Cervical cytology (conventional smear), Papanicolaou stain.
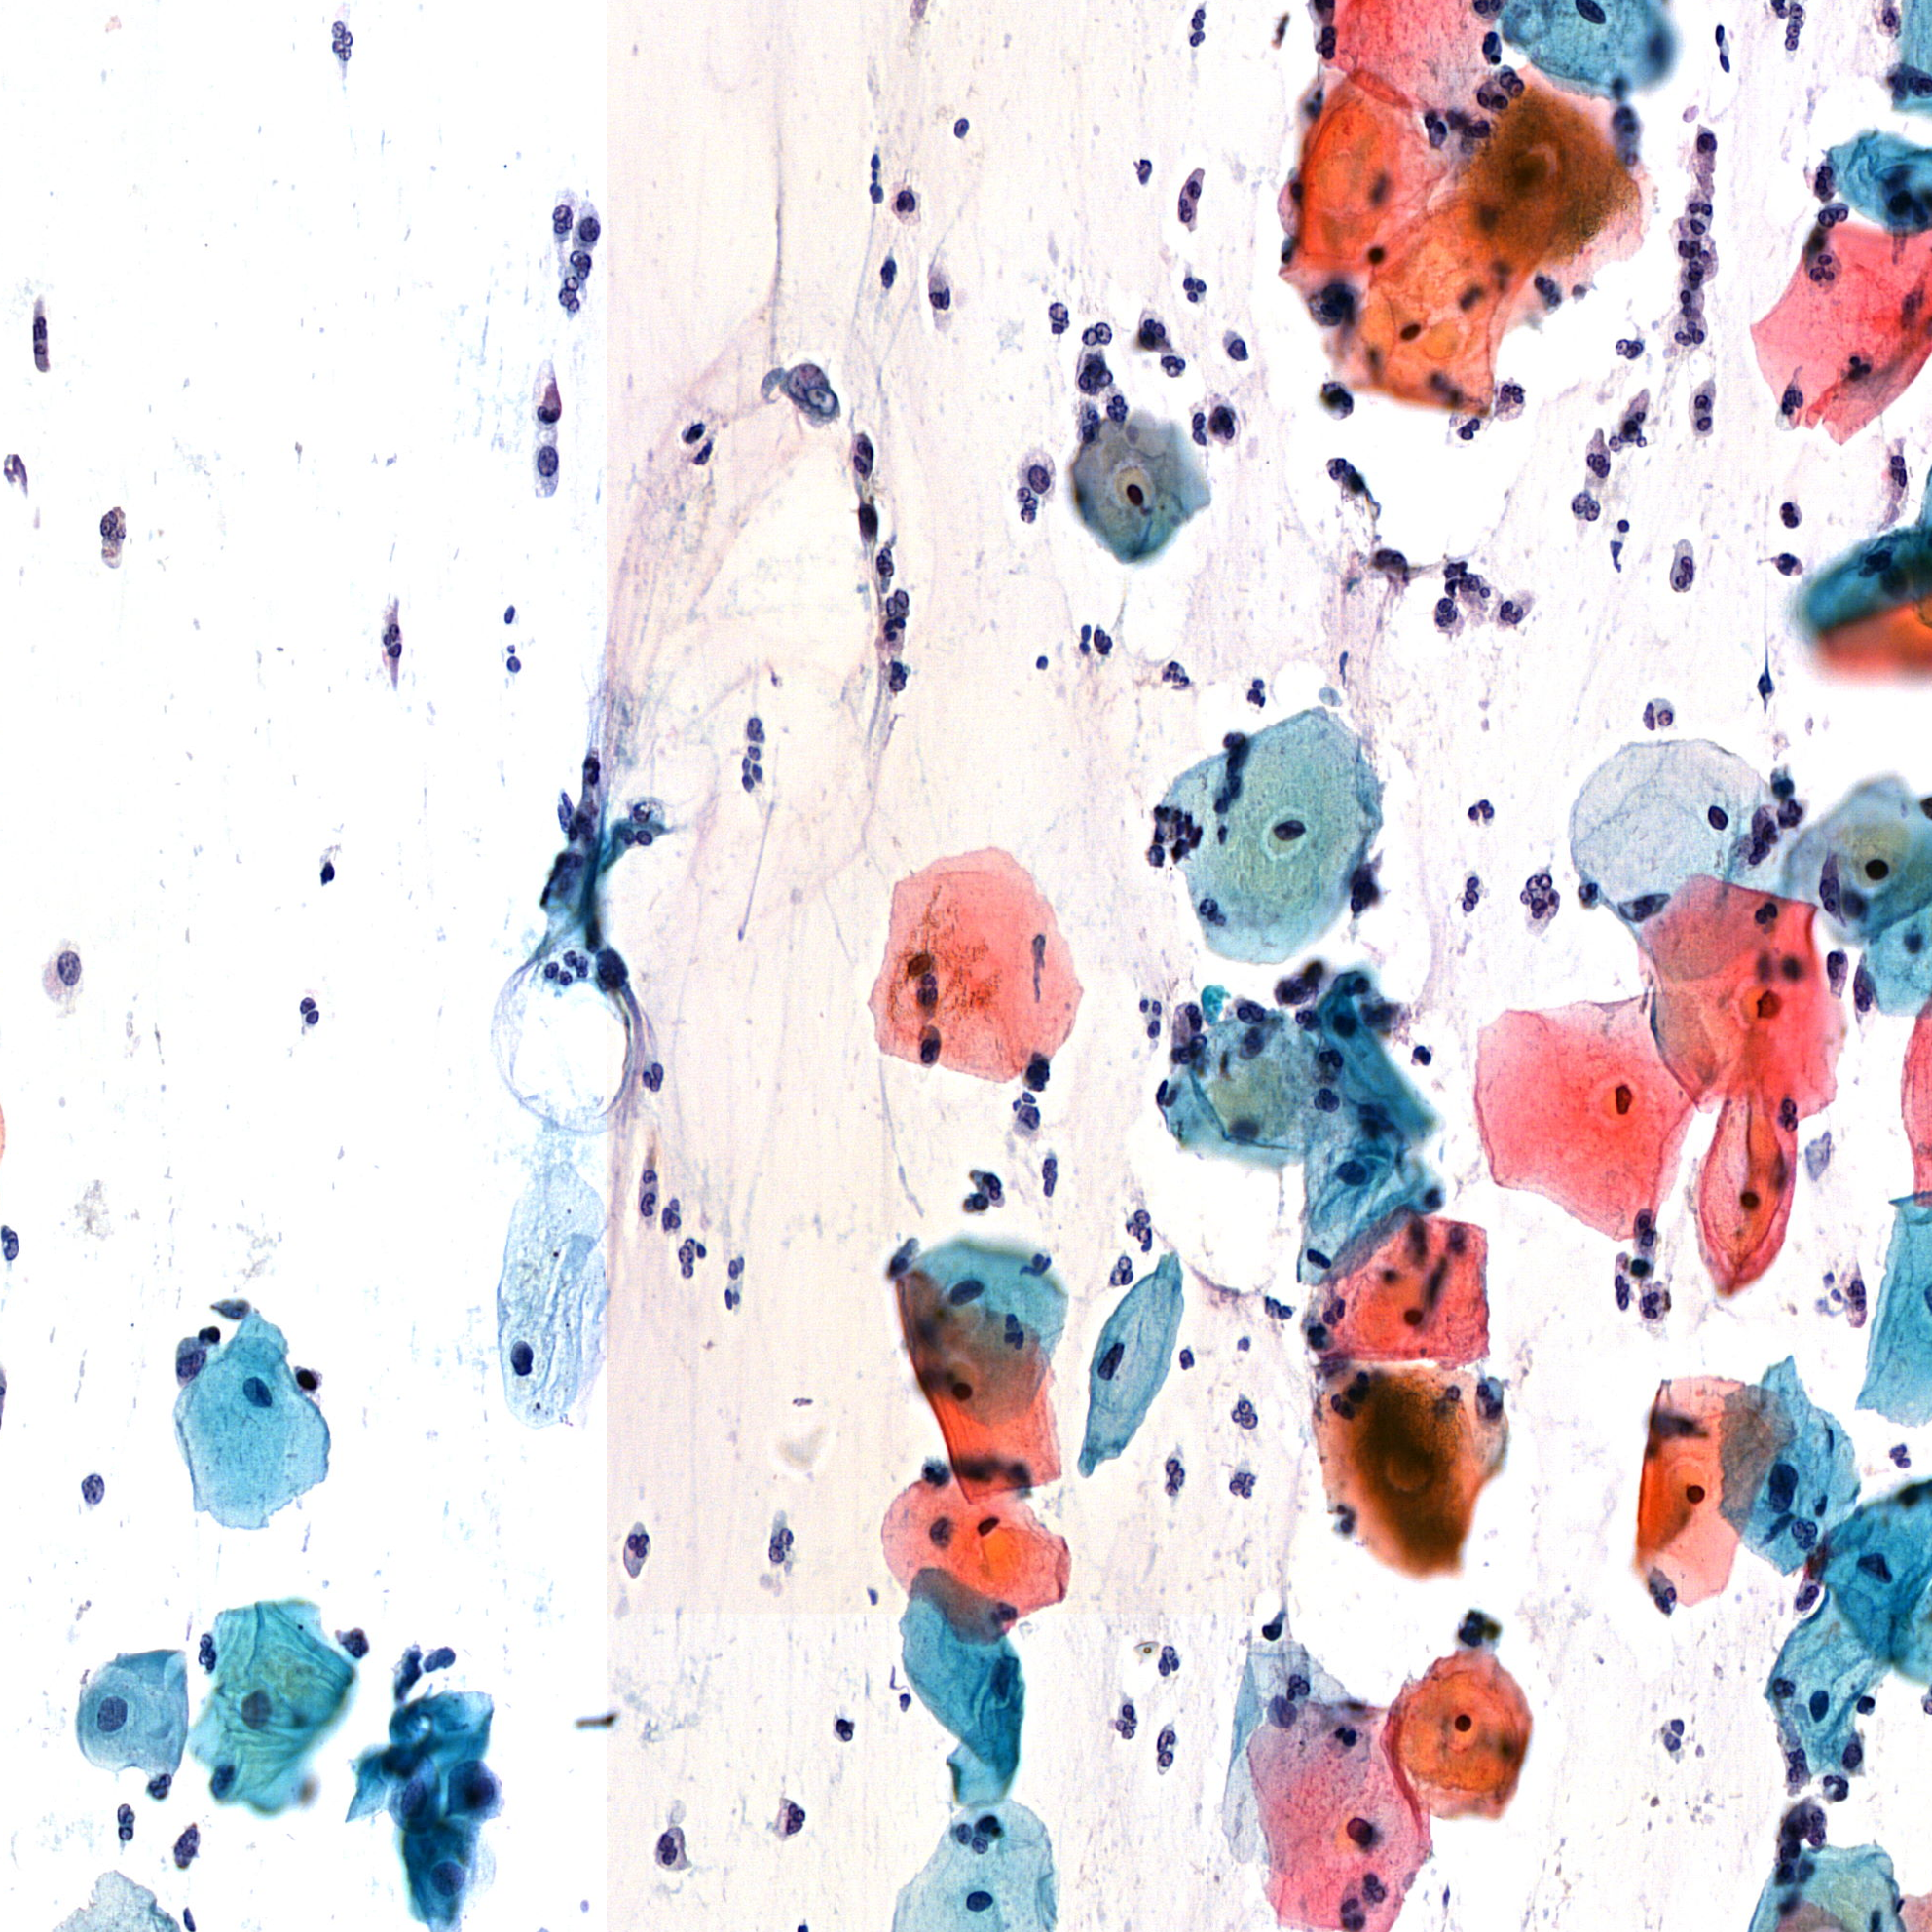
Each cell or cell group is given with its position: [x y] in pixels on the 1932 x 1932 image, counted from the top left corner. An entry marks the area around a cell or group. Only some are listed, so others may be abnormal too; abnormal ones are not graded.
Abnormal cells (epithelial cell abnormality): [428 1764]
Normal cells (NILM): [1138 489]; [1272 836]; [1675 870]; [1869 894]; [981 969]; [980 1333]; [1137 1362]; [253 1421]; [223 1704]; [1333 1744]